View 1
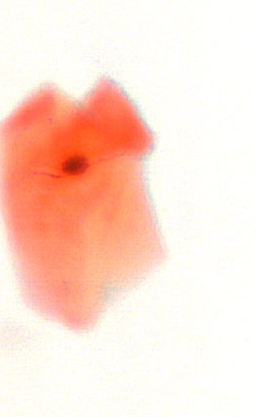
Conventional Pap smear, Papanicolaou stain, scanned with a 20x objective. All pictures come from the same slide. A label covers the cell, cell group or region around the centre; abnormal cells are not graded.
Screening result: not interpretable
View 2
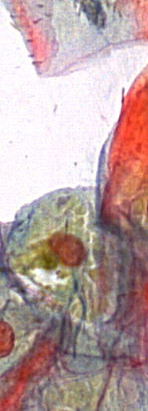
Screening result: no epithelial abnormality (NILM)
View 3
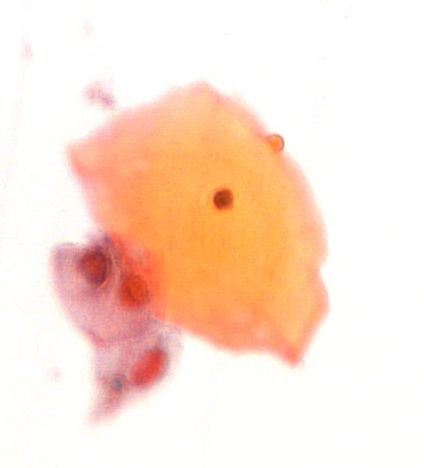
Screening result: no epithelial abnormality (NILM)
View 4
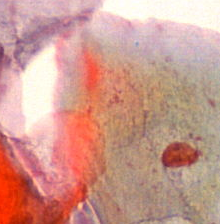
Screening result: no epithelial abnormality (NILM)